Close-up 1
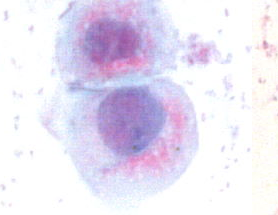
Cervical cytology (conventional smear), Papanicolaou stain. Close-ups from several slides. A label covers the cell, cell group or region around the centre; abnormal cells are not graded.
{"screening_result": "abnormal cells (epithelial cell abnormality)"}
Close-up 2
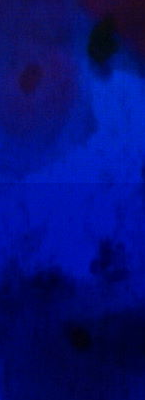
{"screening_result": "not interpretable"}